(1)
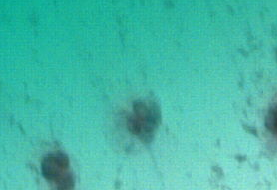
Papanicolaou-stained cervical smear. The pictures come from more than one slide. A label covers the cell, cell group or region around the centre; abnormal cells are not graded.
Not suitable for evaluation.
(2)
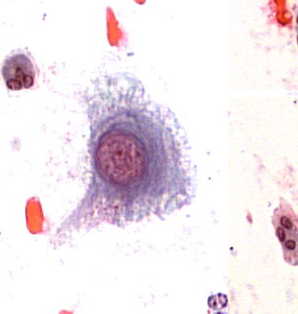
Seen here: negative for intraepithelial lesion or malignancy (NILM).
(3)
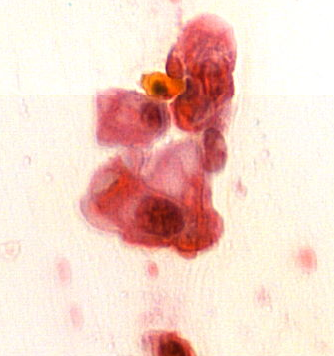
Seen here: not suitable for evaluation.
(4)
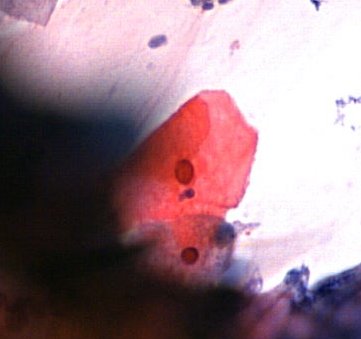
Classified as negative for intraepithelial lesion or malignancy (NILM).
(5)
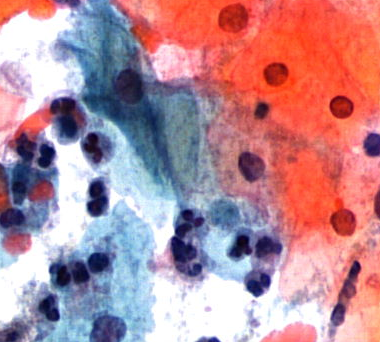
Read as negative for intraepithelial lesion or malignancy (NILM).